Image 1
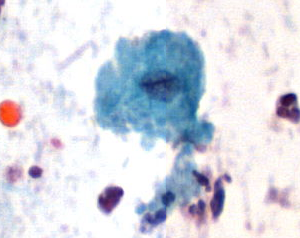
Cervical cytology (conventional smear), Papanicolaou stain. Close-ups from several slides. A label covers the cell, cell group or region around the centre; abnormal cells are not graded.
Read as normal cells (NILM).
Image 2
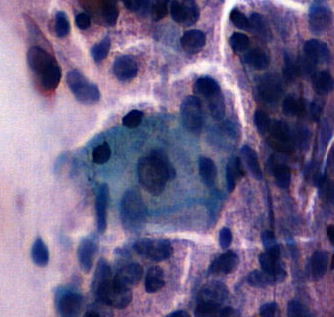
Interpretation: normal cells (NILM).
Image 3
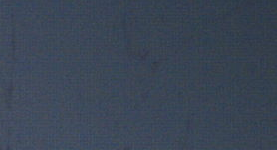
Seen here: not suitable for evaluation.
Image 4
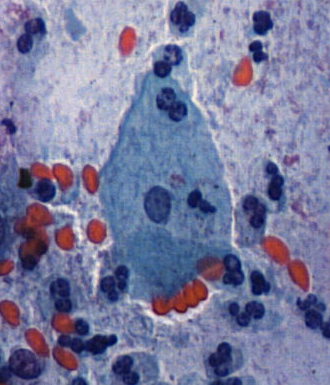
Seen here: normal cells (NILM).
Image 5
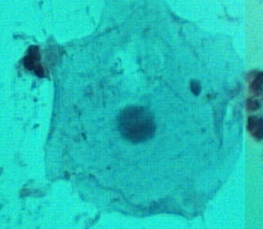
Interpretation: normal cells (NILM).